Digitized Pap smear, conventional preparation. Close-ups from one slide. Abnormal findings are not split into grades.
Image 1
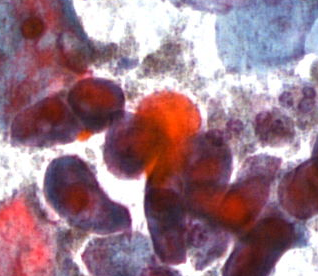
{"screening_result": "not interpretable"}
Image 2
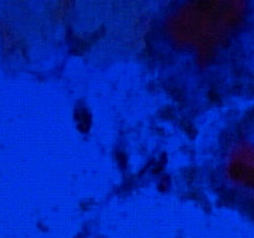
{"screening_result": "not interpretable"}
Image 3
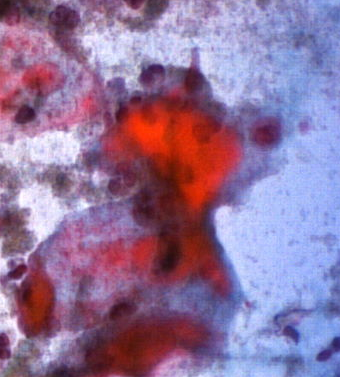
{"screening_result": "not interpretable"}
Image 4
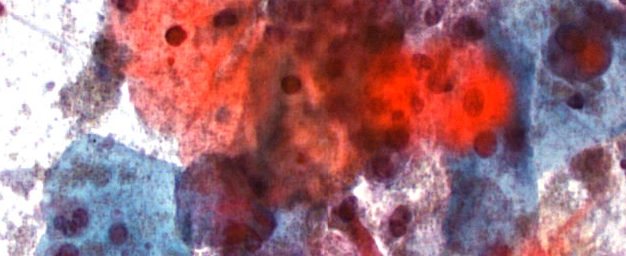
{"screening_result": "normal cells (NILM)"}